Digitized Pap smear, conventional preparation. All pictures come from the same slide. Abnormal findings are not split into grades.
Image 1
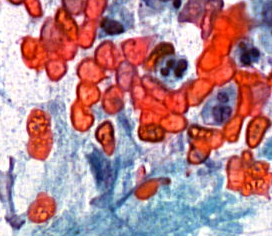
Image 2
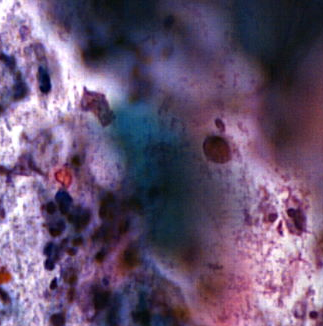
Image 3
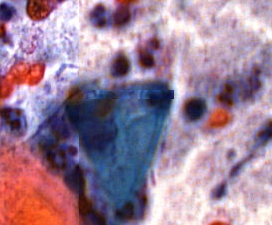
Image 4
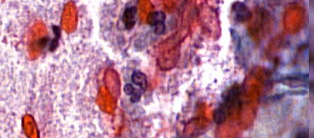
Image 1: unsuitable for assessment
Image 2: unsuitable for assessment
Image 3: unsuitable for assessment
Image 4: unsuitable for assessment